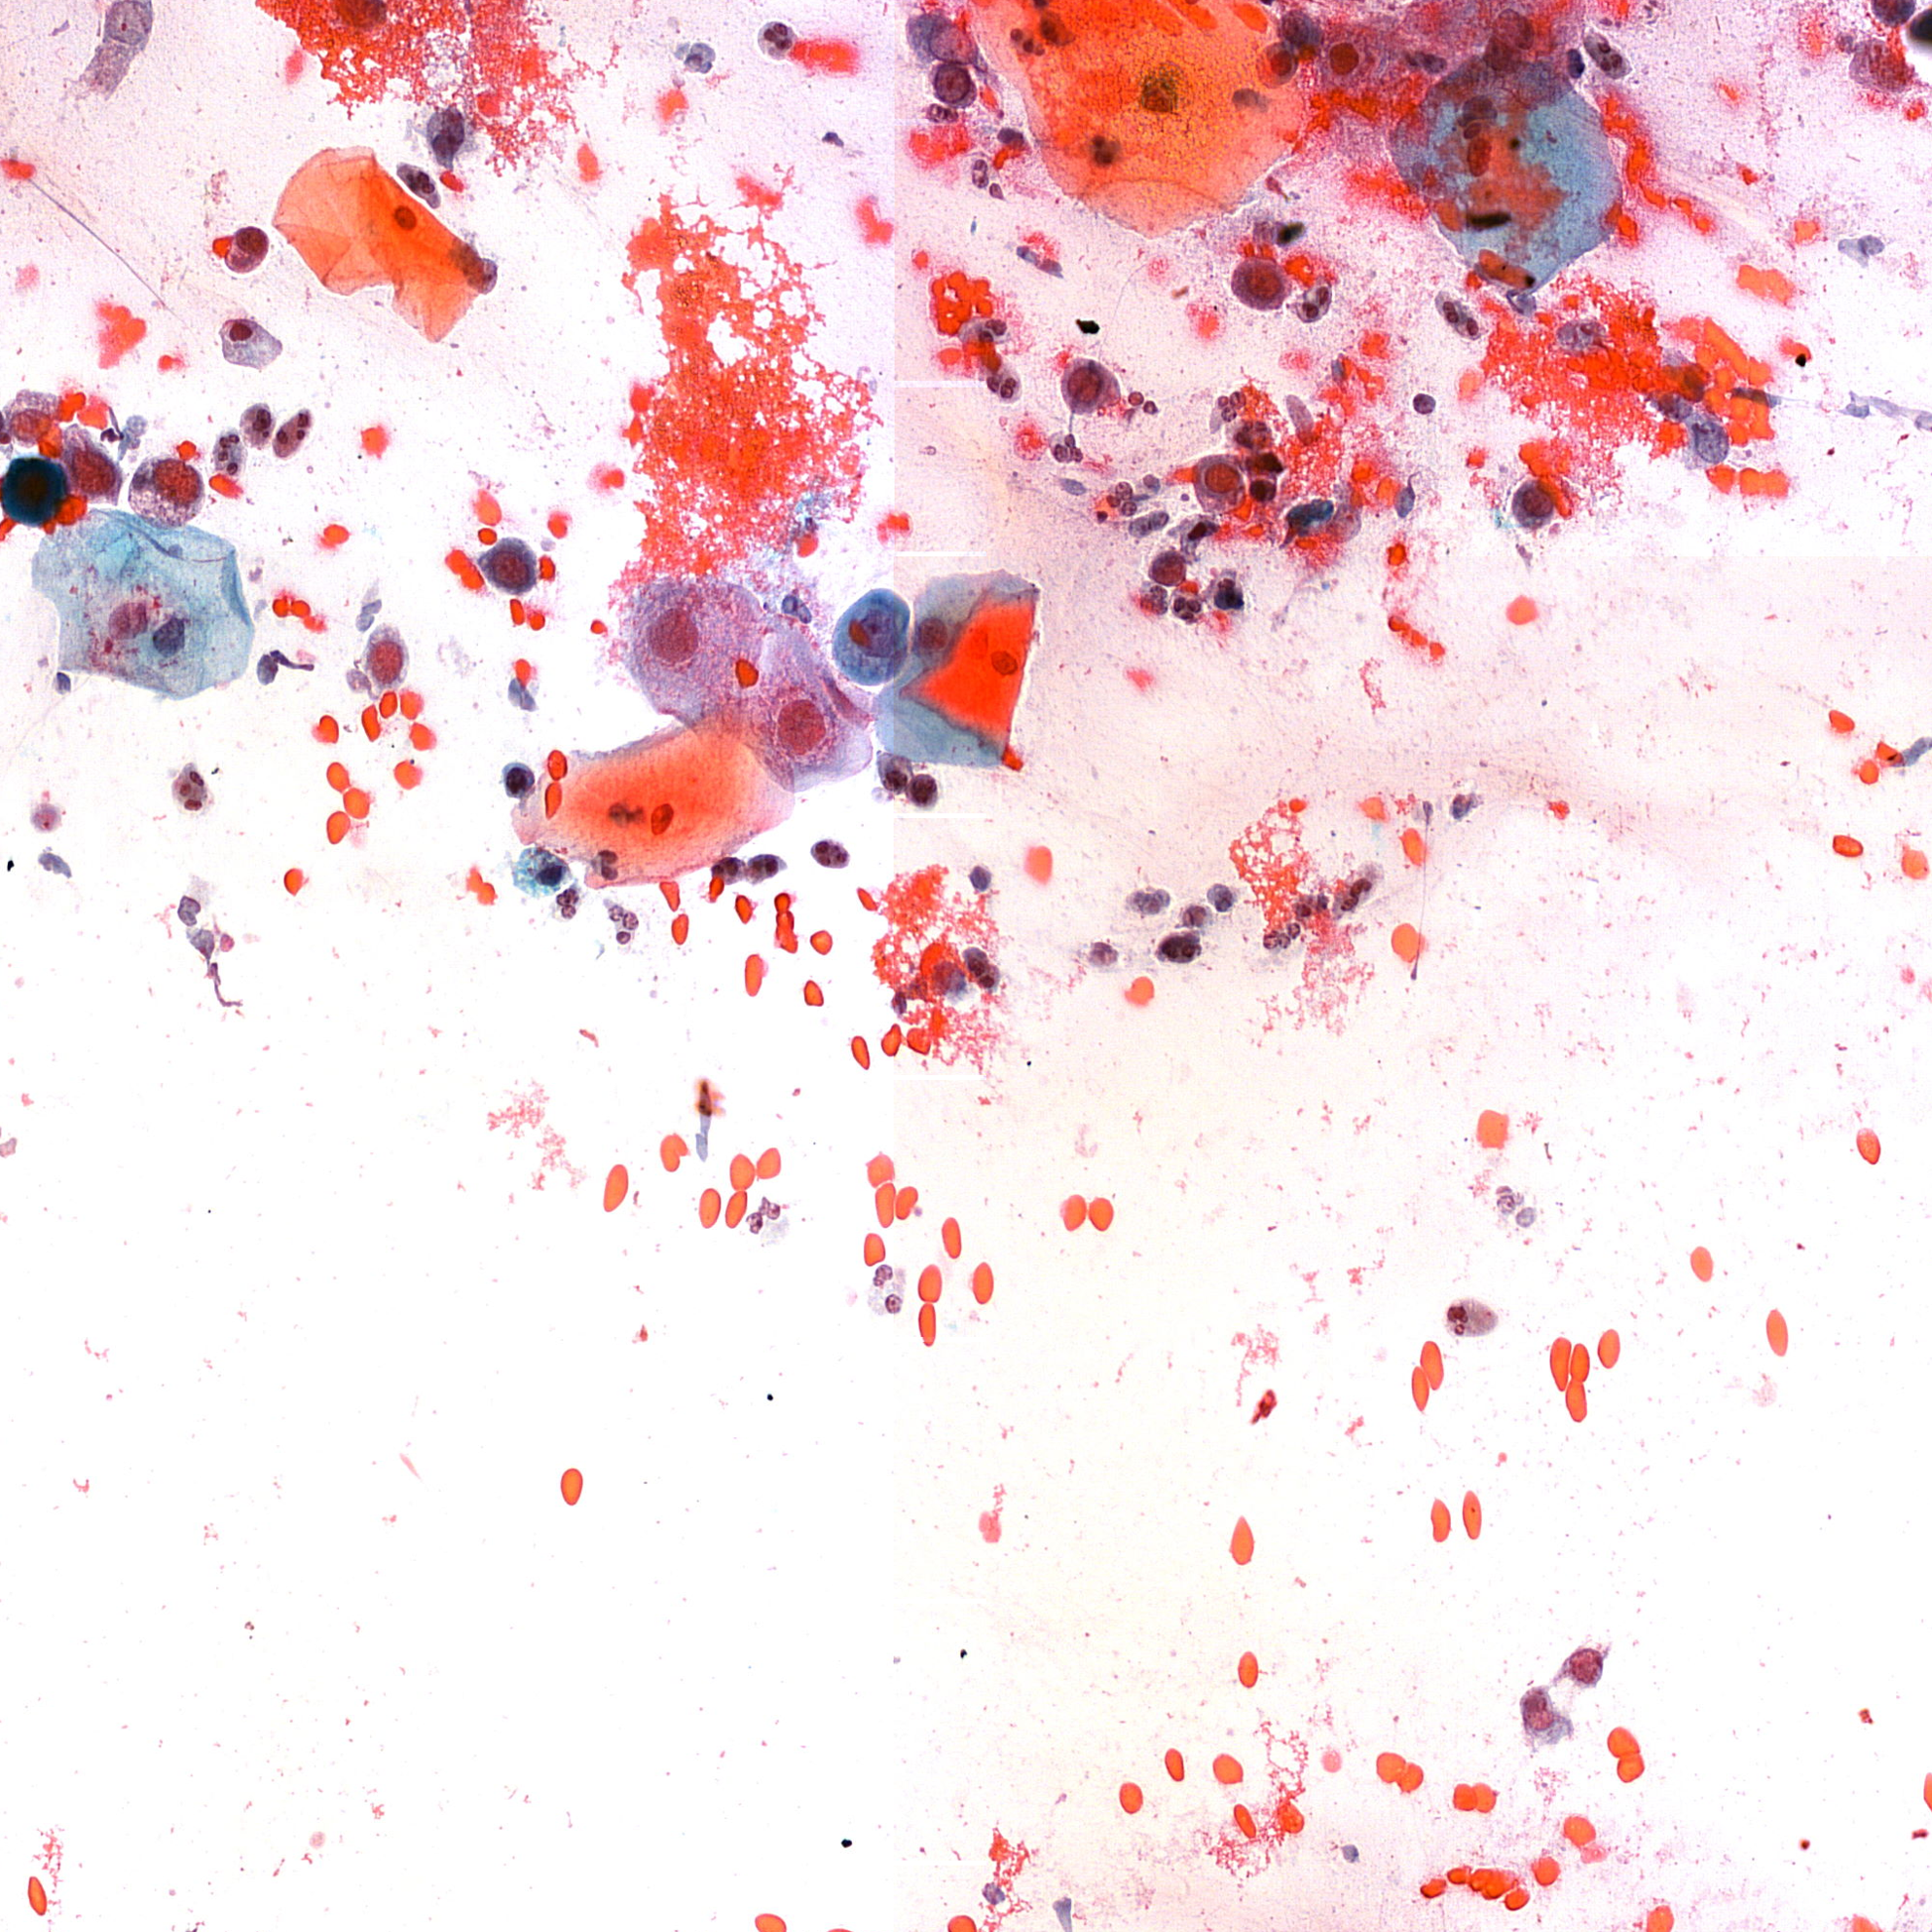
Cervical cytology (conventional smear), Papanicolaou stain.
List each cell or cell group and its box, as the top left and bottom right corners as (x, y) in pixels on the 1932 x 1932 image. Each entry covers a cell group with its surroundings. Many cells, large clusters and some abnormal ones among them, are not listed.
Abnormal cells (epithelial cell abnormality): (581, 499), (852, 750); (776, 611), (991, 821); (427, 628), (910, 997)
Normal, NILM: (0, 426), (340, 787)